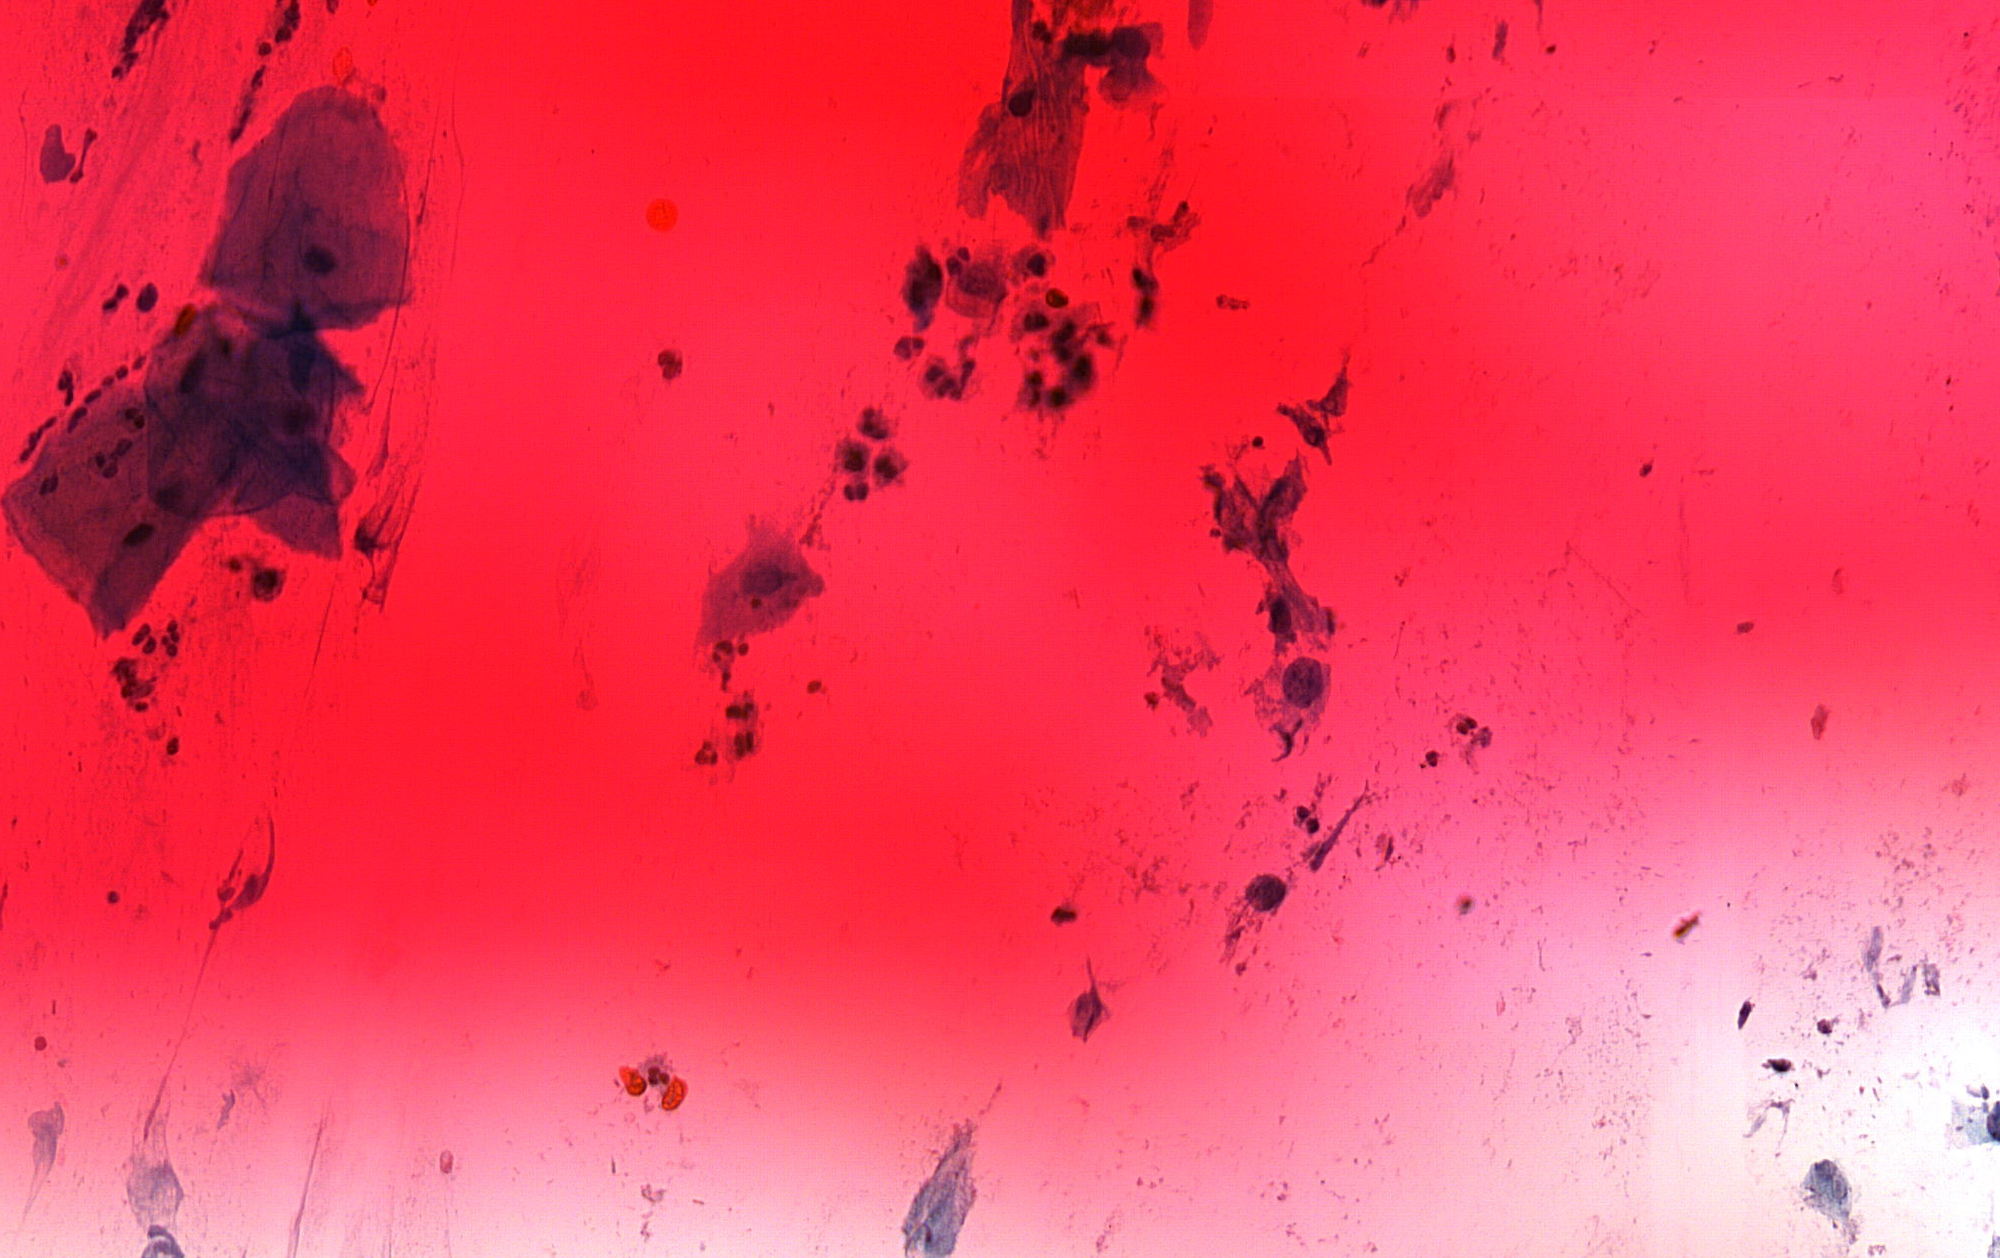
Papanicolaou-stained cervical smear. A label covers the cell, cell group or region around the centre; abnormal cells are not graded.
Interpretation: not suitable for evaluation.